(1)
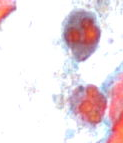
Papanicolaou-stained cervical smear.
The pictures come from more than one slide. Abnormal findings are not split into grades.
Read as unsuitable for assessment.
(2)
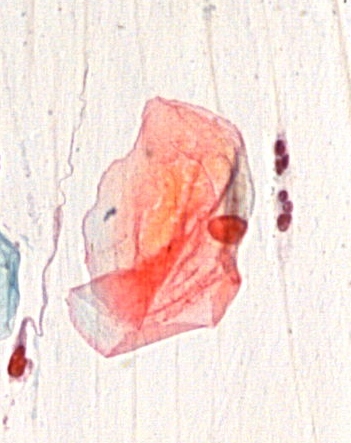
Classified as normal cells (NILM).
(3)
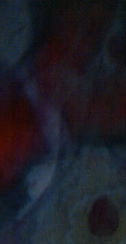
Seen here: unsuitable for assessment.
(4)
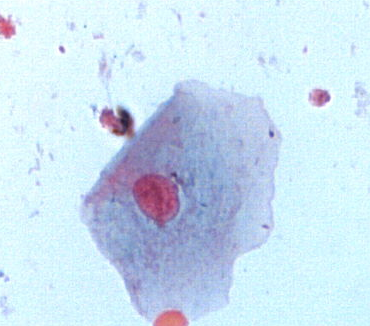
Read as normal cells (NILM).
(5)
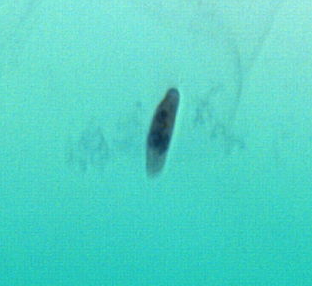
Seen here: unsuitable for assessment.
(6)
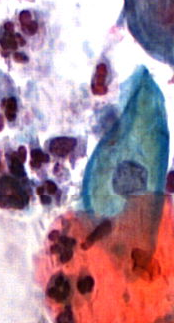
Normal cells (NILM).